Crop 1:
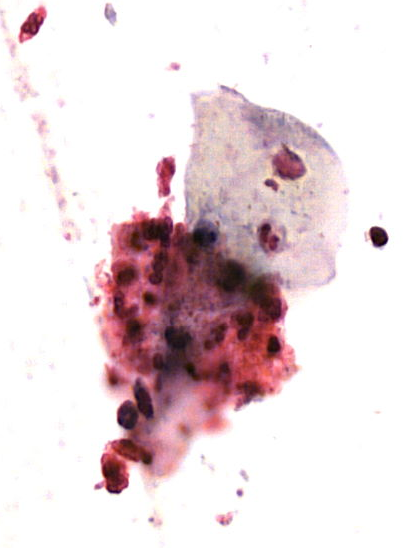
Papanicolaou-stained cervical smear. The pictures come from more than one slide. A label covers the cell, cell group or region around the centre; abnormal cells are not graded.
Read as negative for intraepithelial lesion or malignancy (NILM).
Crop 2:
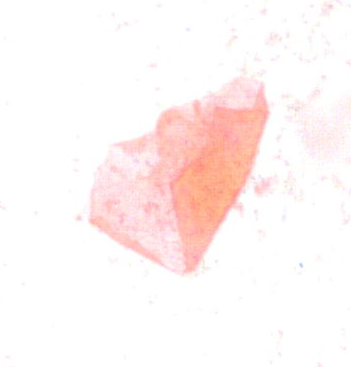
Not suitable for evaluation.
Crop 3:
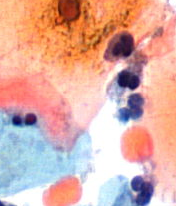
Not suitable for evaluation.